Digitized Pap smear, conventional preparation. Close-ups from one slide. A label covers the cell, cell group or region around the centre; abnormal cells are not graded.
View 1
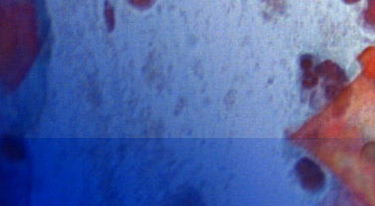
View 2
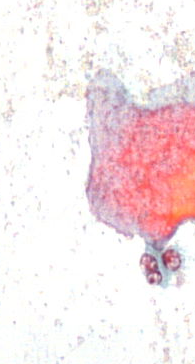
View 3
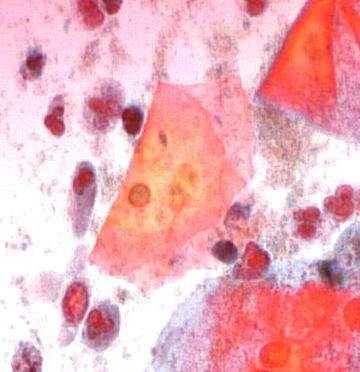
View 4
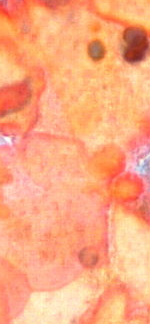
{"view_1": "not interpretable", "view_2": "not interpretable", "view_3": "normal cells (NILM)", "view_4": "not interpretable"}